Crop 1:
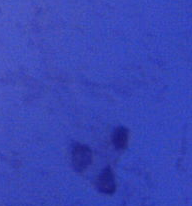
Cervical cytology (conventional smear), Papanicolaou stain.
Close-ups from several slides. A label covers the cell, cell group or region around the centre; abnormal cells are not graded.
Classified as not interpretable.
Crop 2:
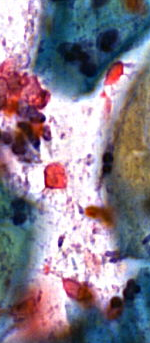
Not interpretable.
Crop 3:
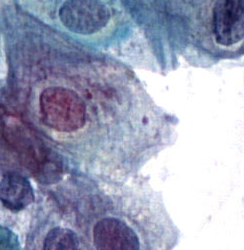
Interpretation: no epithelial abnormality (NILM).
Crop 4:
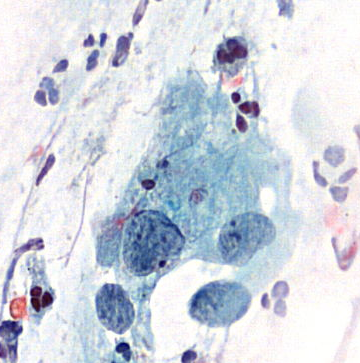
Read as abnormal cells (epithelial cell abnormality).
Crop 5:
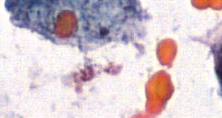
Interpretation: not interpretable.